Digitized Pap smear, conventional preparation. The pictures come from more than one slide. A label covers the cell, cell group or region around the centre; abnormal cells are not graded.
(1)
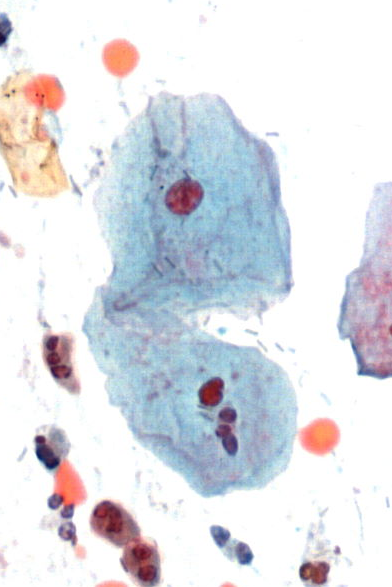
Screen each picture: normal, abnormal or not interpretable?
Interpretation: negative for intraepithelial lesion or malignancy (NILM).
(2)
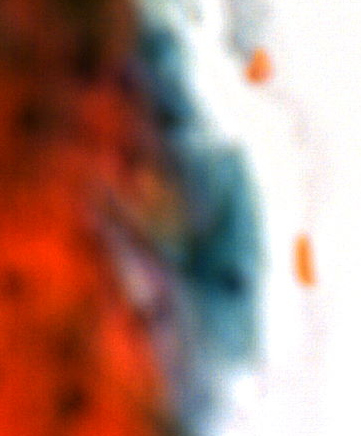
Interpretation: not suitable for evaluation.
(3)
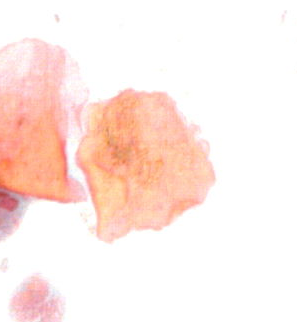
Seen here: not suitable for evaluation.
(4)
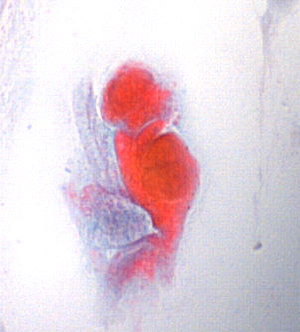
Read as negative for intraepithelial lesion or malignancy (NILM).
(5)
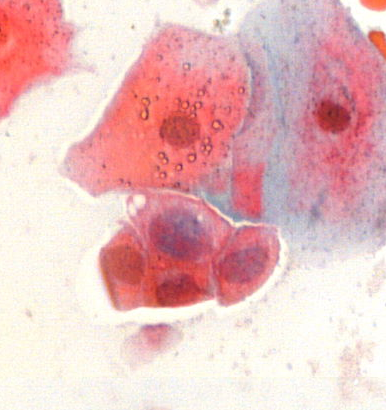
Seen here: epithelial cell abnormality.